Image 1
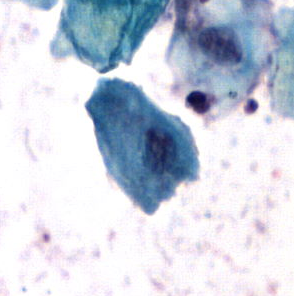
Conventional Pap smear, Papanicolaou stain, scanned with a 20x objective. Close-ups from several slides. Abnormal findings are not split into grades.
{"screening_result": "abnormal cells (epithelial cell abnormality)"}
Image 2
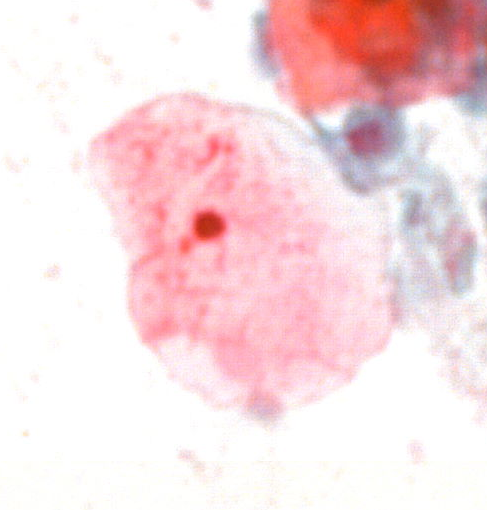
{"screening_result": "abnormal cells (epithelial cell abnormality)"}
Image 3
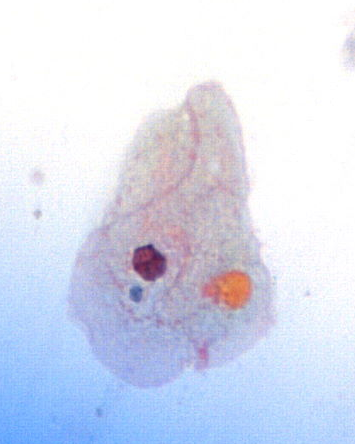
{"screening_result": "normal cells (NILM)"}